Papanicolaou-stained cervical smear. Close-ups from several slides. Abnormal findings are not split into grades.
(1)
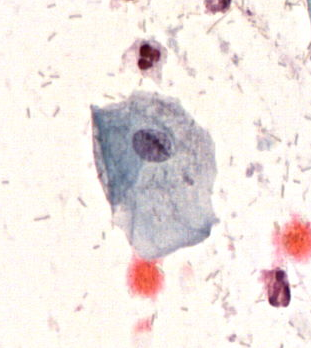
Seen here: no epithelial abnormality (NILM).
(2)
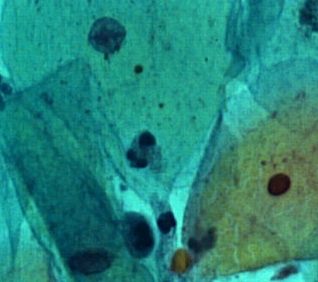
Read as no epithelial abnormality (NILM).
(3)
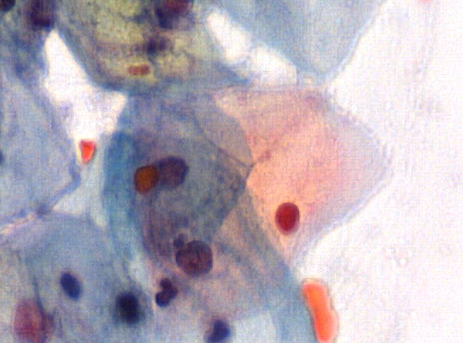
Seen here: no epithelial abnormality (NILM).
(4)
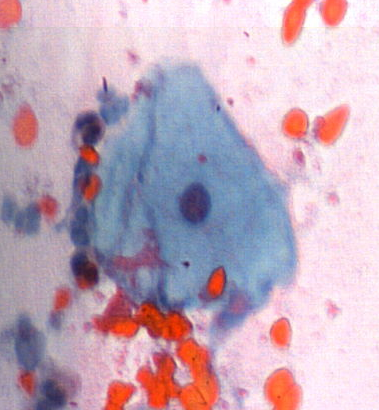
Interpretation: no epithelial abnormality (NILM).
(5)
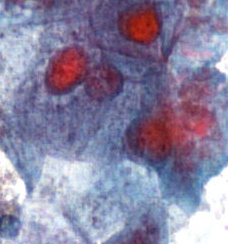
Interpretation: no epithelial abnormality (NILM).